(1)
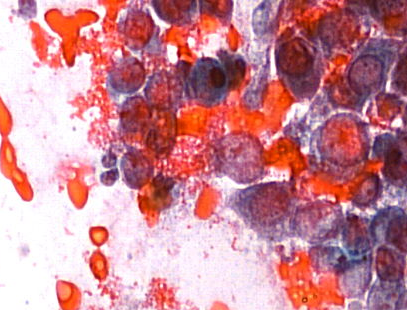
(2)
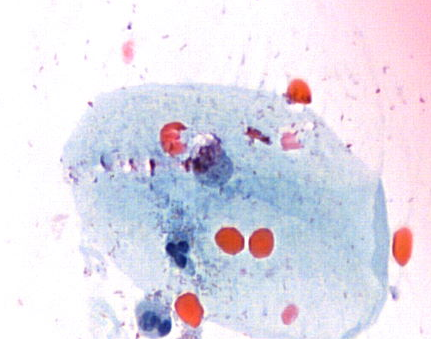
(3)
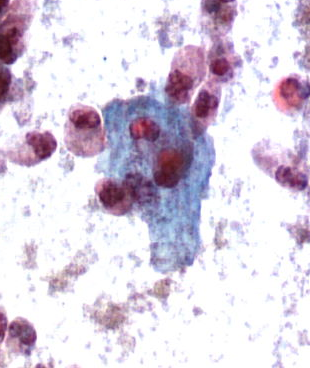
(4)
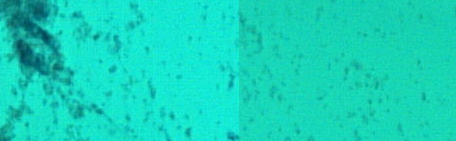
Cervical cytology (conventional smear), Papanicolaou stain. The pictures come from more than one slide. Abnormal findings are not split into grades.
{"image_1": "normal cells (NILM)", "image_2": "normal cells (NILM)", "image_3": "normal cells (NILM)", "image_4": "not interpretable"}